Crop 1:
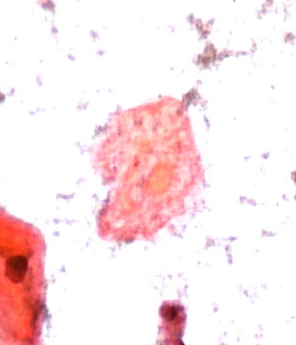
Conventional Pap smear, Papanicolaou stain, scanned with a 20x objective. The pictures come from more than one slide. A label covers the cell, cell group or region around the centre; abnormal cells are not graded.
Classified as not interpretable.
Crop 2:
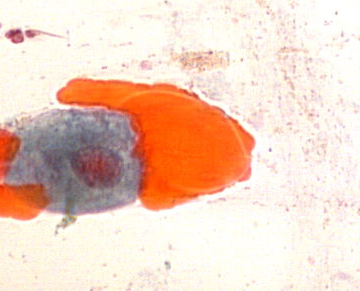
Read as abnormal cells (epithelial cell abnormality).
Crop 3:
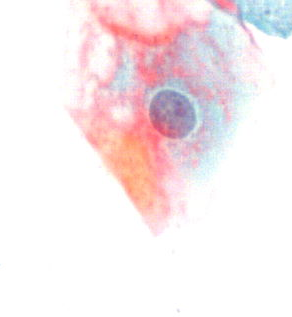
Seen here: normal, NILM.
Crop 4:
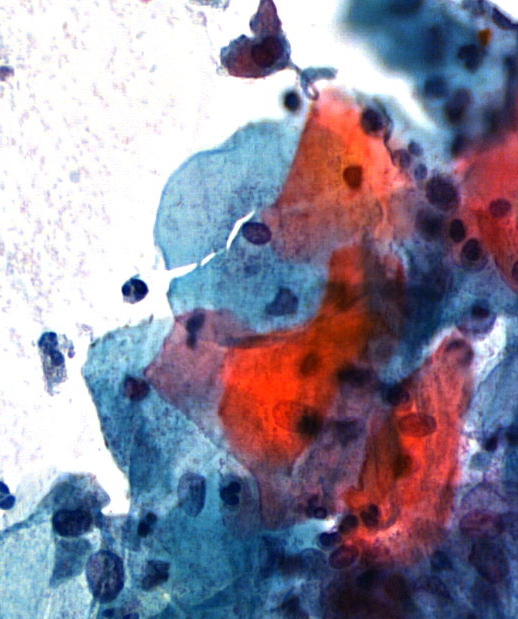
Interpretation: normal, NILM.
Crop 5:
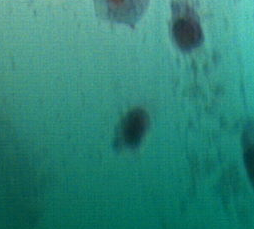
Not interpretable.
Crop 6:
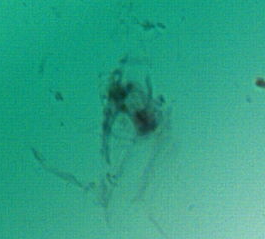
Read as not interpretable.
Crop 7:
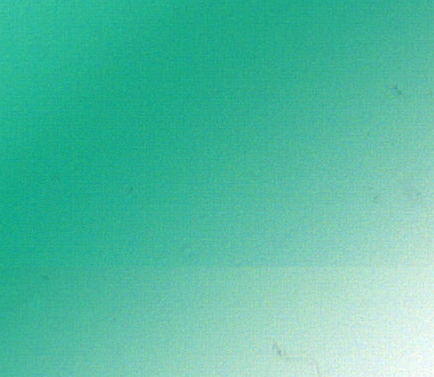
Seen here: not interpretable.
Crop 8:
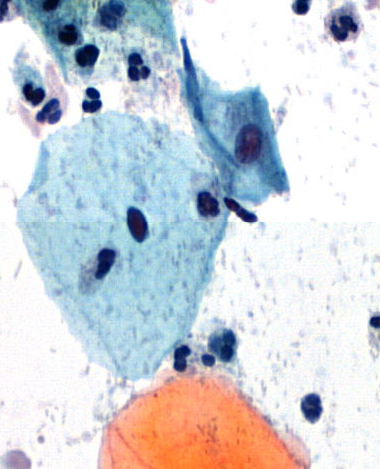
Read as normal, NILM.